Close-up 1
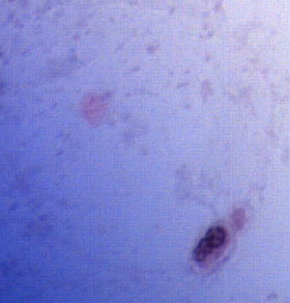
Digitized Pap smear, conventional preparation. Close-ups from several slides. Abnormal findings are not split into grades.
Interpretation: not suitable for evaluation.
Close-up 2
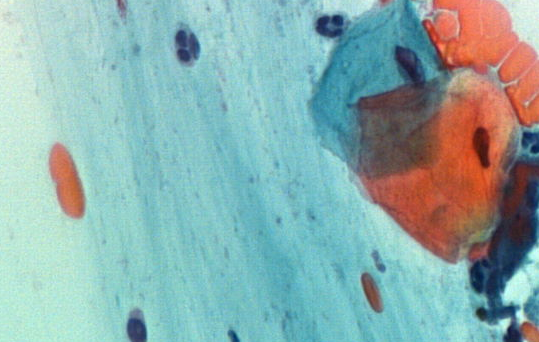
Read as negative for intraepithelial lesion or malignancy (NILM).
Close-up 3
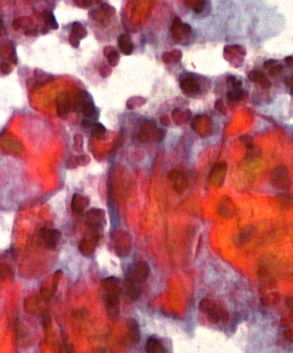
Read as not suitable for evaluation.
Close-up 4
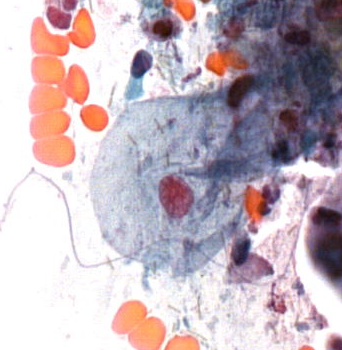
Interpretation: negative for intraepithelial lesion or malignancy (NILM).
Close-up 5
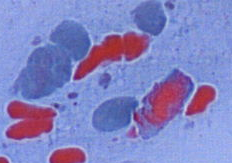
Not suitable for evaluation.